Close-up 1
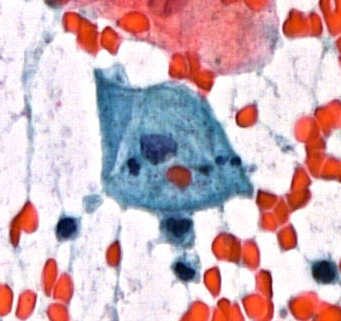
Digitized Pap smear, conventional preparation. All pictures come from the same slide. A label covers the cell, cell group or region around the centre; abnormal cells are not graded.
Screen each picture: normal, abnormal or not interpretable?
Negative for intraepithelial lesion or malignancy (NILM).
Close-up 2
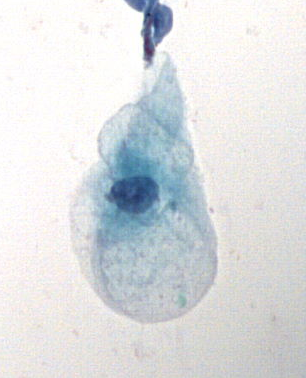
Negative for intraepithelial lesion or malignancy (NILM).
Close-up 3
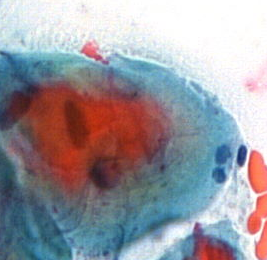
Negative for intraepithelial lesion or malignancy (NILM).
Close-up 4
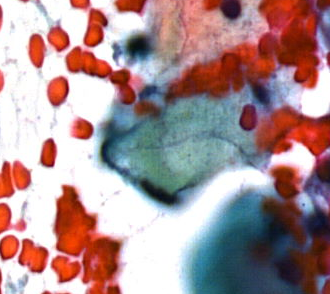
Classified as negative for intraepithelial lesion or malignancy (NILM).
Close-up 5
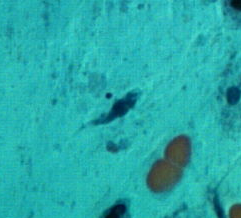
Not interpretable.